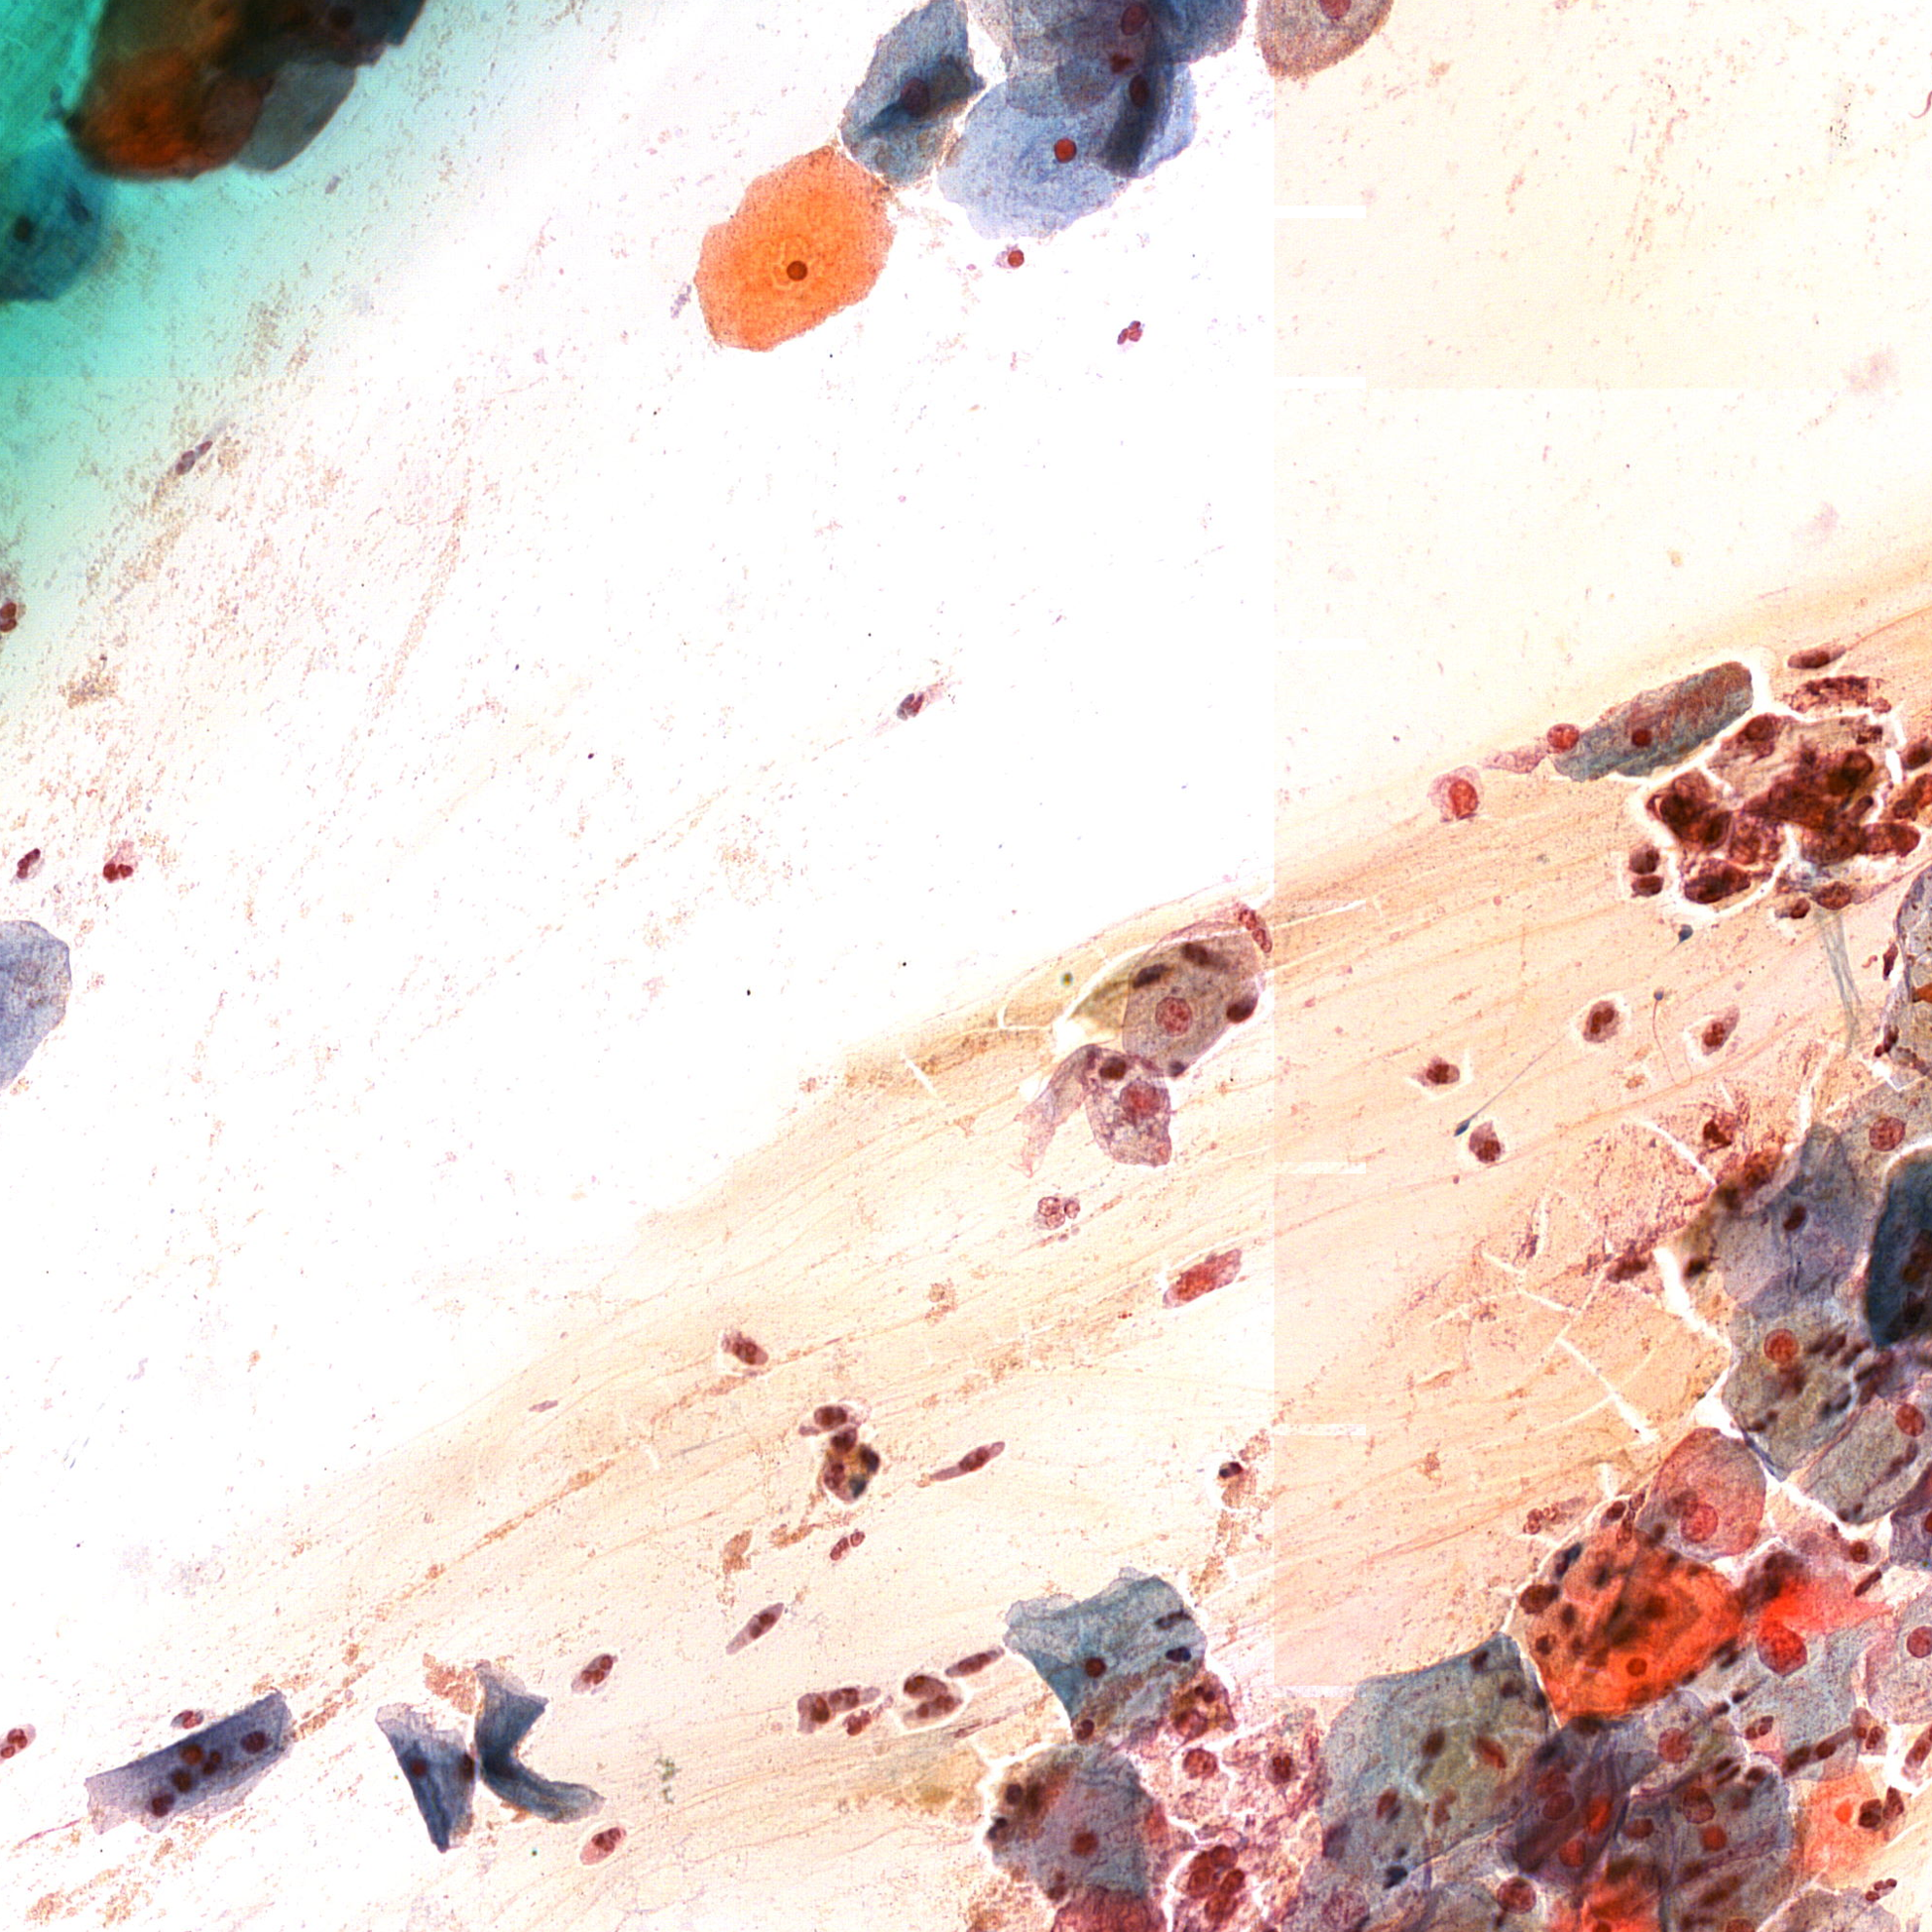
Conventional Pap smear, Papanicolaou stain, scanned with a 20x objective.
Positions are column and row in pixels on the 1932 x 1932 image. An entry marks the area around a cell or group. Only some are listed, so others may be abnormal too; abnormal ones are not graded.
Normal, NILM at column 1166, row 29
Normal, NILM at column 1069, row 149
Normal, NILM at column 797, row 253
Epithelial cell abnormality at column 1204, row 982
Normal, NILM at column 1923, row 1510
Normal, NILM at column 166, row 1814